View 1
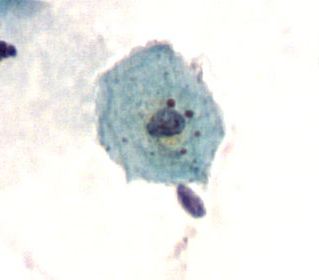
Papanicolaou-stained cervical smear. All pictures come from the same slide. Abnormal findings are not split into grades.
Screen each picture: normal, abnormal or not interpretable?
Read as negative for intraepithelial lesion or malignancy (NILM).
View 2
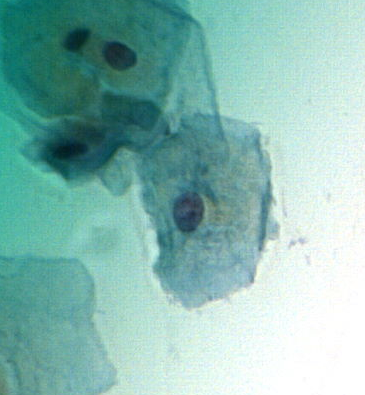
Classified as negative for intraepithelial lesion or malignancy (NILM).
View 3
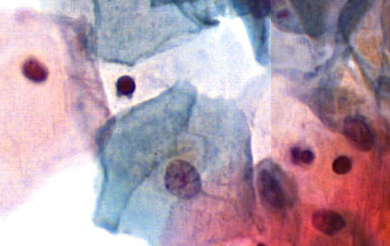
Classified as negative for intraepithelial lesion or malignancy (NILM).
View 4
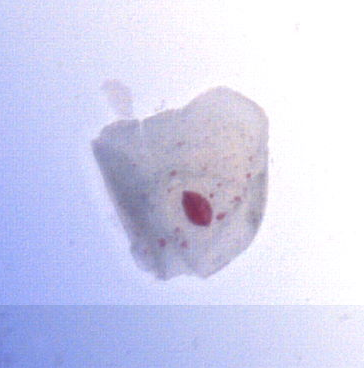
Classified as negative for intraepithelial lesion or malignancy (NILM).